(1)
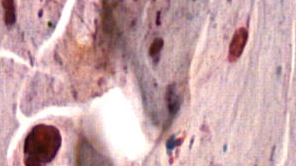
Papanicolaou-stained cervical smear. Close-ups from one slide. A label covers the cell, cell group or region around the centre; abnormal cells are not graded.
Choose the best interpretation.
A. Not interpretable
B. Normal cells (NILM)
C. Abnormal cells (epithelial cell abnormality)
A. Not interpretable
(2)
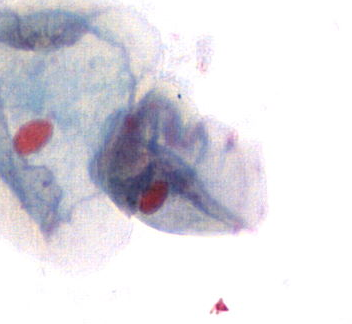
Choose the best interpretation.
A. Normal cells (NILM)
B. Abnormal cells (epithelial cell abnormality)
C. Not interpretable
A. Normal cells (NILM)
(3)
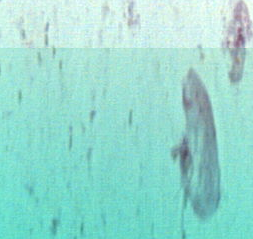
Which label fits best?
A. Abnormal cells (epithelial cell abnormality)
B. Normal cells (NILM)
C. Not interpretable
C. Not interpretable